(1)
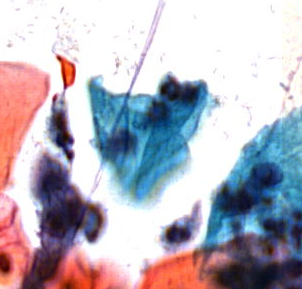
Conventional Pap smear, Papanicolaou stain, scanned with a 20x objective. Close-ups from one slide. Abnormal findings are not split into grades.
{"screening_result": "not interpretable"}
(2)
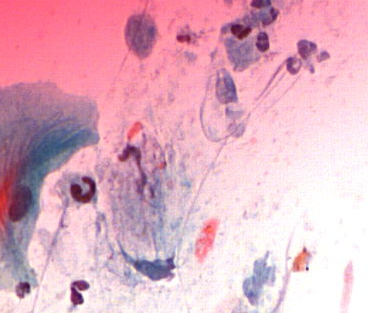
{"screening_result": "not interpretable"}
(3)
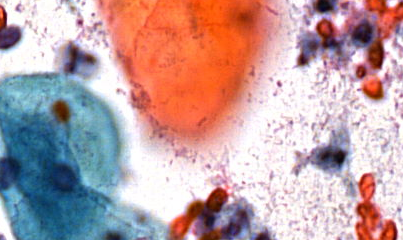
{"screening_result": "not interpretable"}
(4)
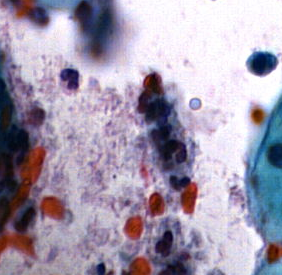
{"screening_result": "not interpretable"}
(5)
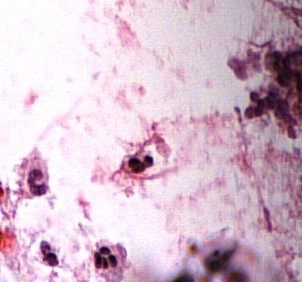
{"screening_result": "not interpretable"}
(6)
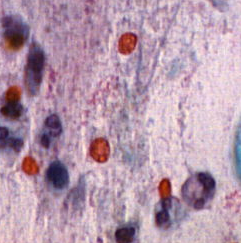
{"screening_result": "not interpretable"}